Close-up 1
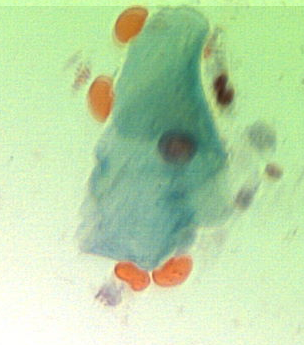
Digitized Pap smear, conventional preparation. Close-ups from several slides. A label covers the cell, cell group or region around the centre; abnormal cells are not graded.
Seen here: normal cells (NILM).
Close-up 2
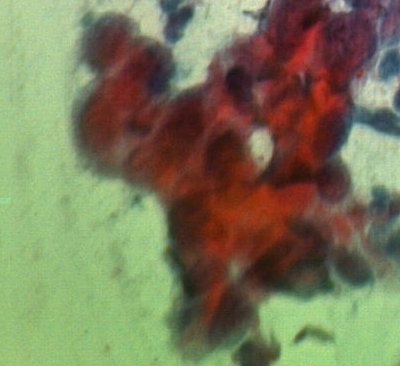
Read as not suitable for evaluation.
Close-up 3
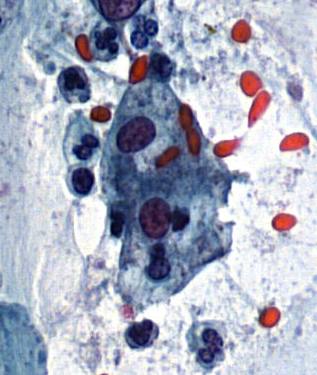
Classified as abnormal cells (epithelial cell abnormality).
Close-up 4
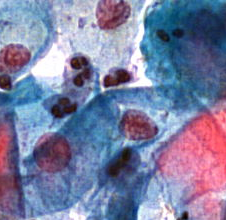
Normal cells (NILM).
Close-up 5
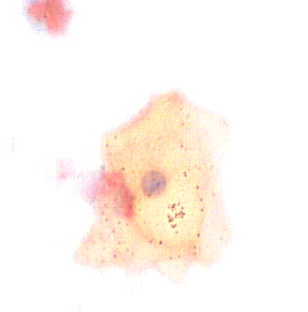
Classified as normal cells (NILM).